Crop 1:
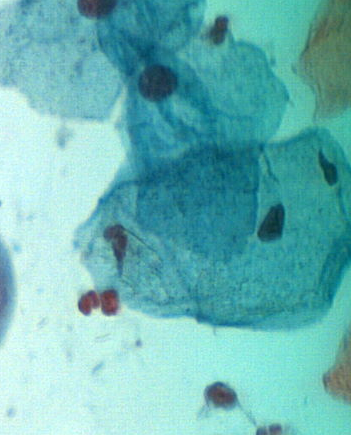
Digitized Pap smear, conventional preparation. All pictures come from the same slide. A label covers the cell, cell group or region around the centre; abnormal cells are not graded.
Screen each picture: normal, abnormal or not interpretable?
Read as negative for intraepithelial lesion or malignancy (NILM).
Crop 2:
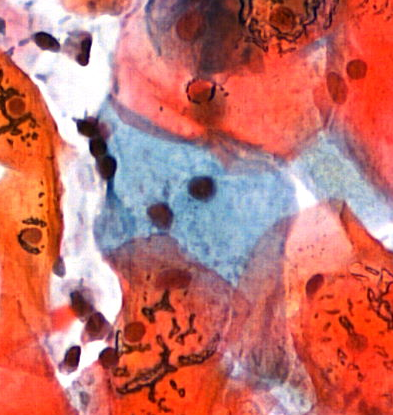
Classified as negative for intraepithelial lesion or malignancy (NILM).